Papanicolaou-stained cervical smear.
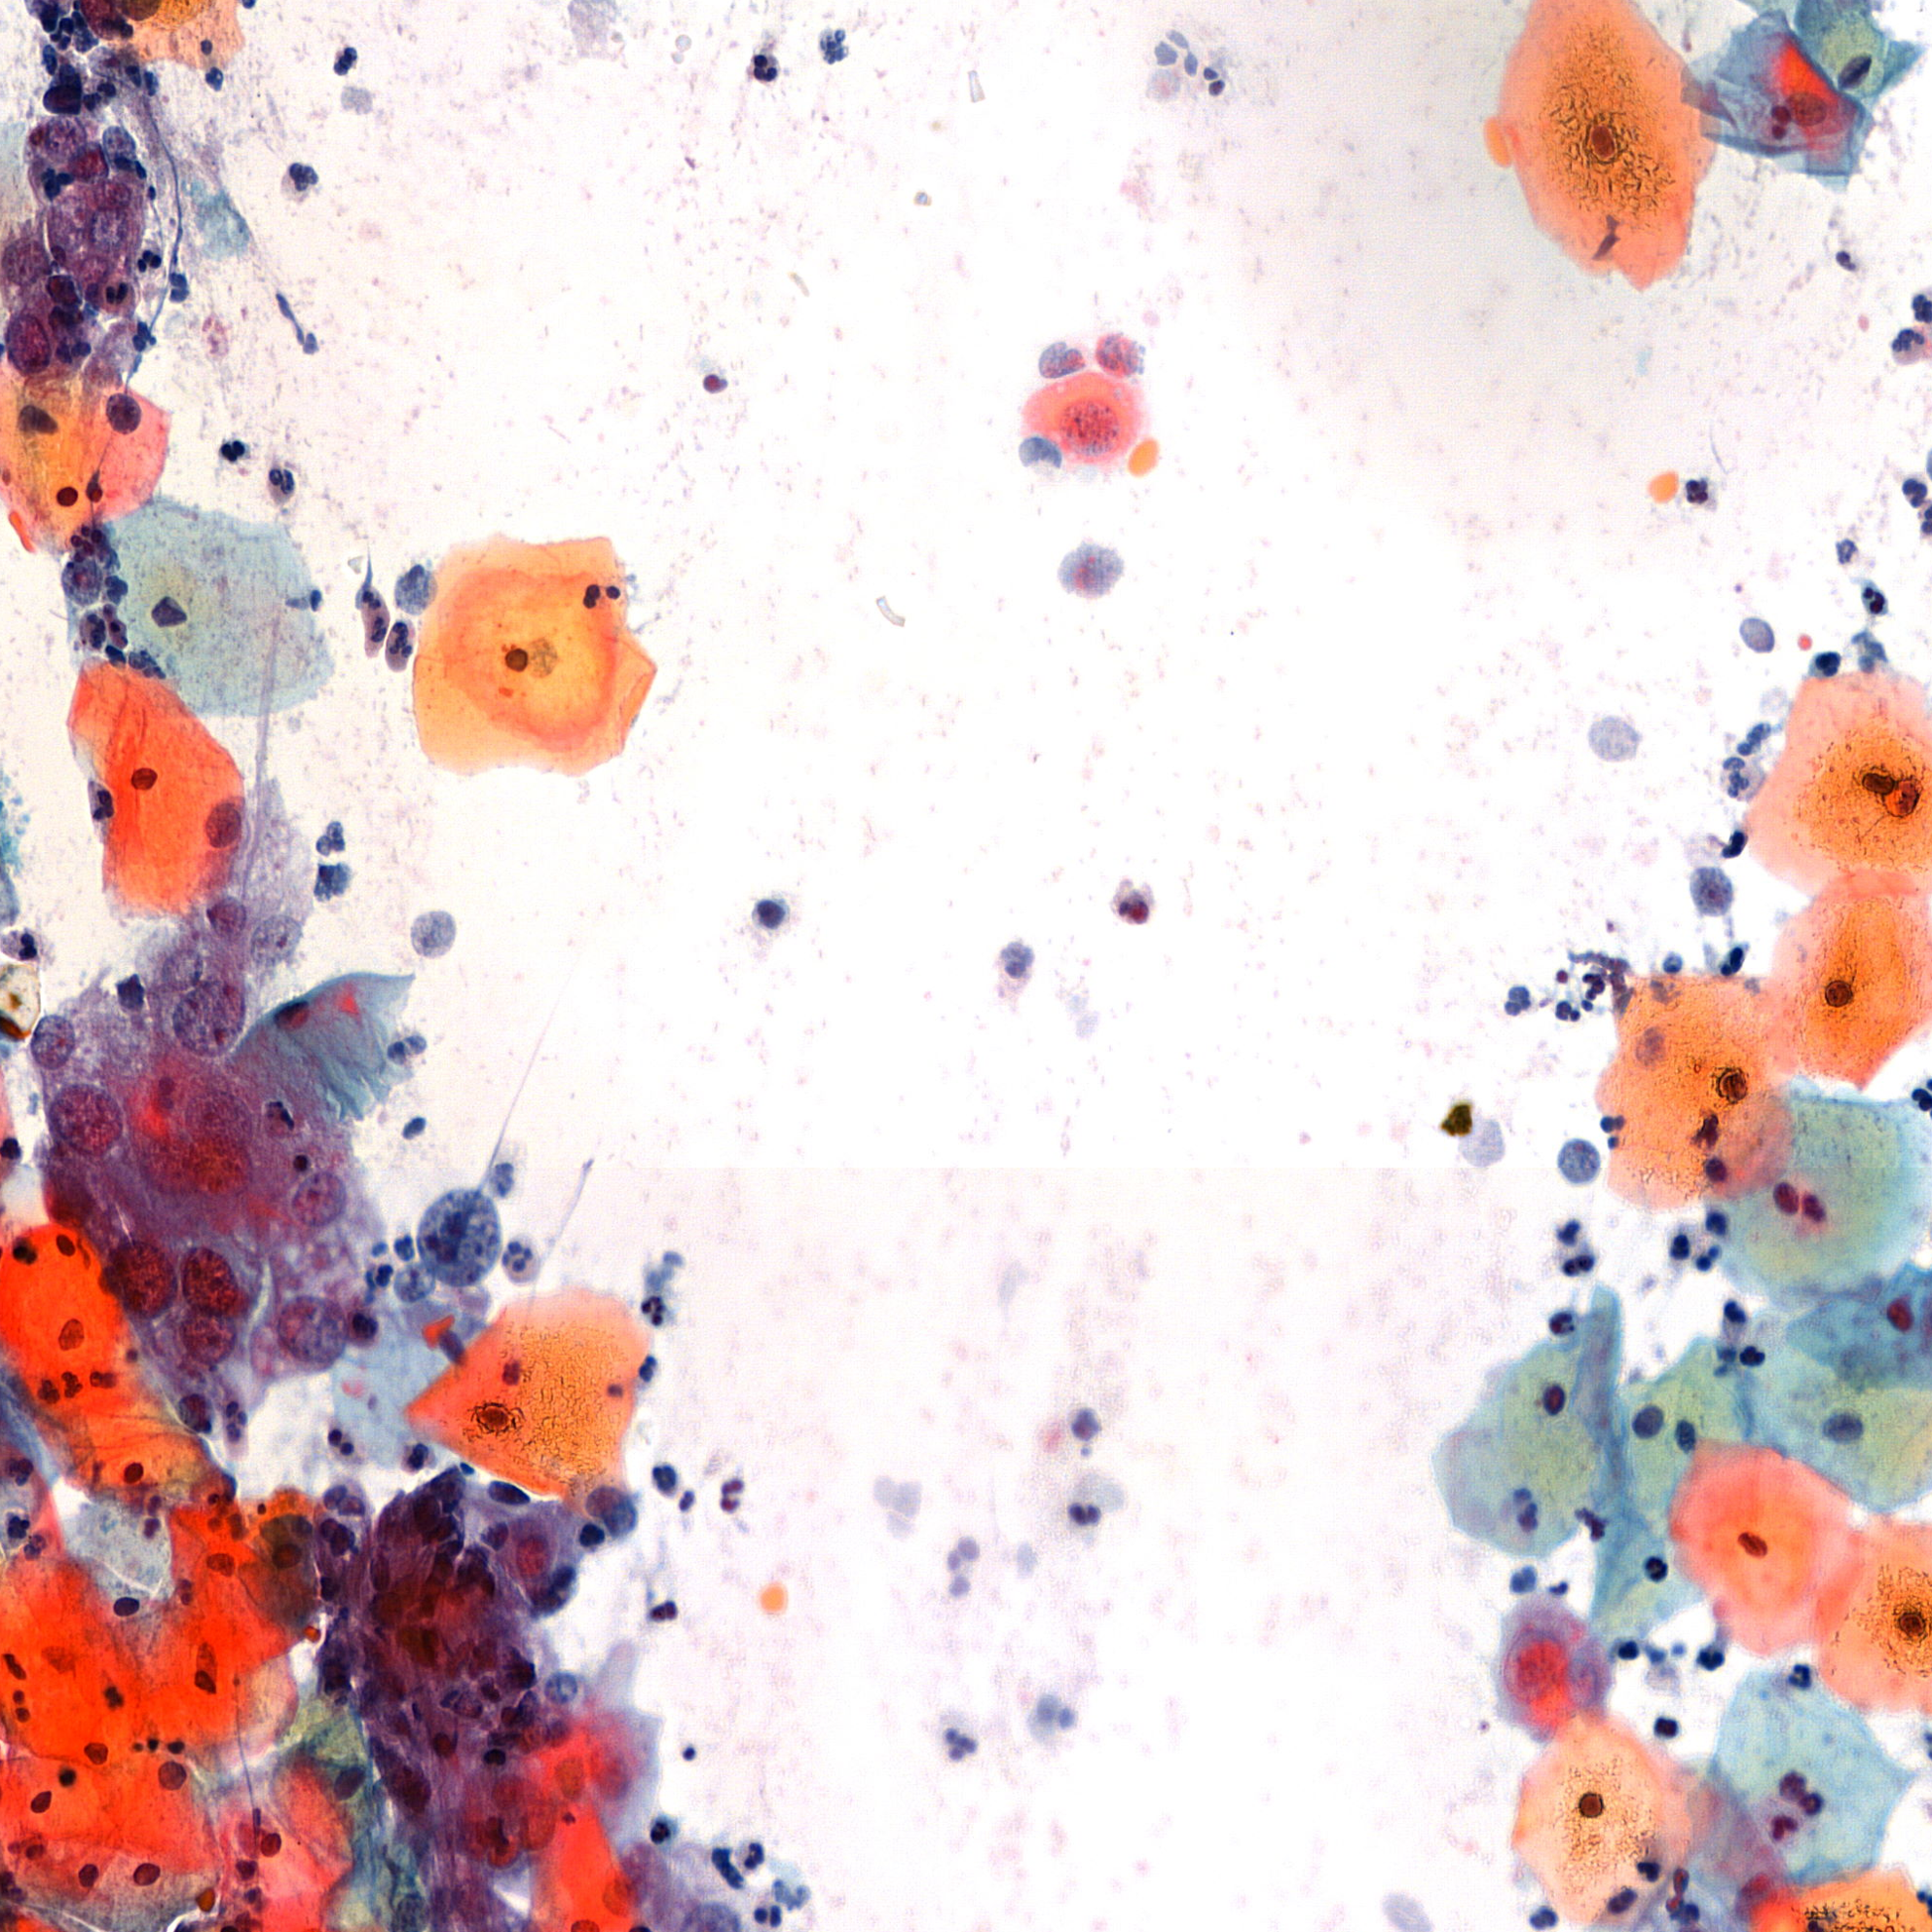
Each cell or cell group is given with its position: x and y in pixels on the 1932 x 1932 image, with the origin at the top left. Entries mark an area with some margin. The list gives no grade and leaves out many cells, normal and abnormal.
- x=1765, y=104: normal, NILM
- x=208, y=607: normal, NILM
- x=1554, y=1433: normal, NILM
- x=1764, y=1758: unsuitable for assessment